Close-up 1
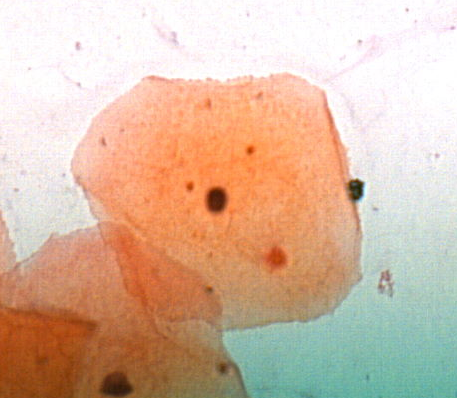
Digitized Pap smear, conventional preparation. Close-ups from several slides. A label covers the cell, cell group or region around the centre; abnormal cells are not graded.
Screening result: negative for intraepithelial lesion or malignancy (NILM)
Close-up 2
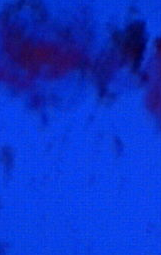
Screening result: not suitable for evaluation
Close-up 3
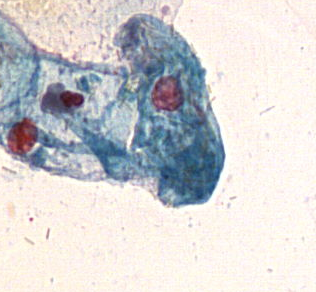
Screening result: negative for intraepithelial lesion or malignancy (NILM)
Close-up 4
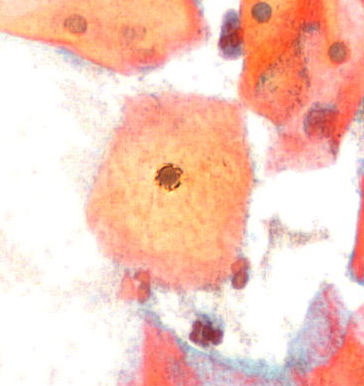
Screening result: not suitable for evaluation
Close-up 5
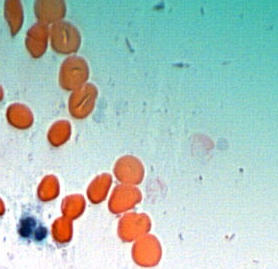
Screening result: not suitable for evaluation